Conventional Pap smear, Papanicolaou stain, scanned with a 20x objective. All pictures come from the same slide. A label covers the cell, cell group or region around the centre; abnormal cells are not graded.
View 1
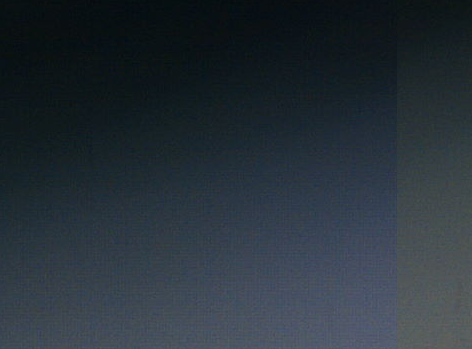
Screening result: unsuitable for assessment
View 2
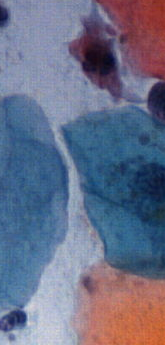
Screening result: unsuitable for assessment
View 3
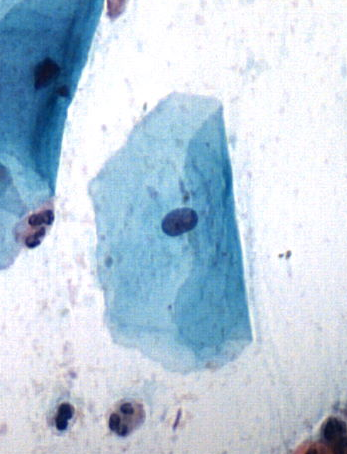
Screening result: no epithelial abnormality (NILM)
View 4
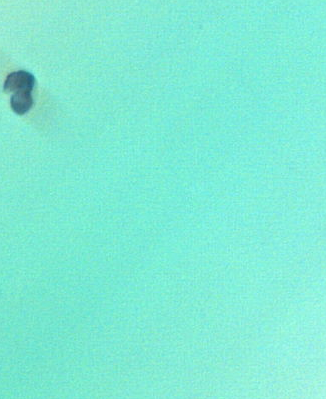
Screening result: unsuitable for assessment
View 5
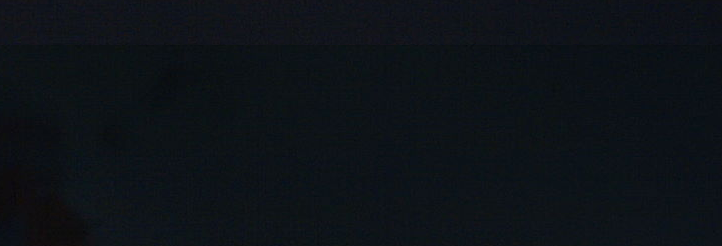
Screening result: unsuitable for assessment
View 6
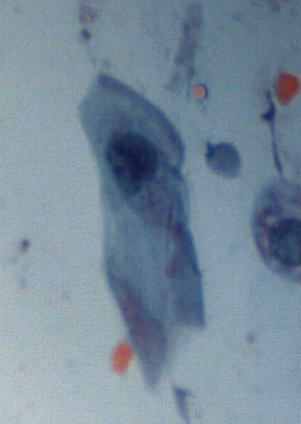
Screening result: epithelial cell abnormality